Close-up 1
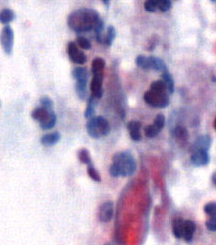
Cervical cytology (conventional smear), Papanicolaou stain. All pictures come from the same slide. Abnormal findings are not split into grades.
Not suitable for evaluation.
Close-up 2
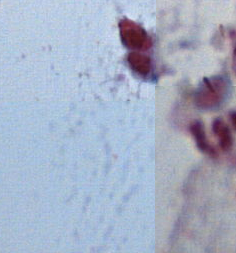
Classified as not suitable for evaluation.
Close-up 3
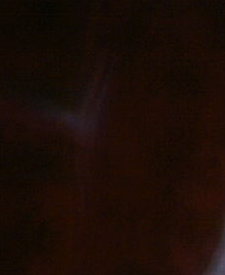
Interpretation: not suitable for evaluation.
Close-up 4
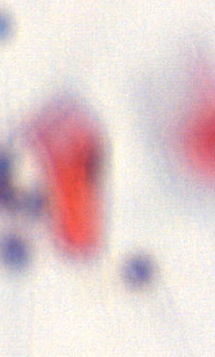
Read as not suitable for evaluation.
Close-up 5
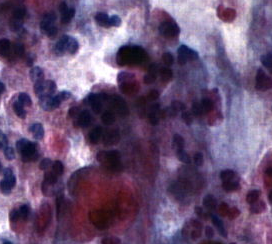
Not suitable for evaluation.
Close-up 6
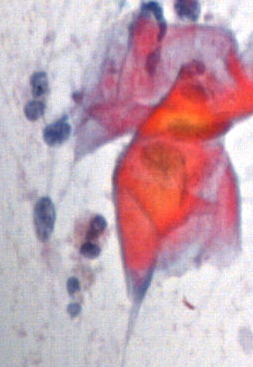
Classified as abnormal epithelial cells.